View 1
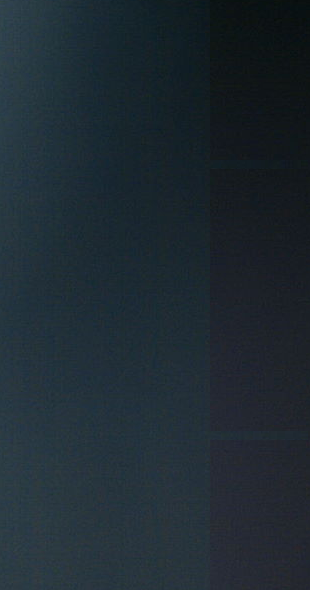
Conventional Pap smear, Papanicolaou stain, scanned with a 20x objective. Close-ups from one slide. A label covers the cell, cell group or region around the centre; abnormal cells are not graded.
Screening result: unsuitable for assessment
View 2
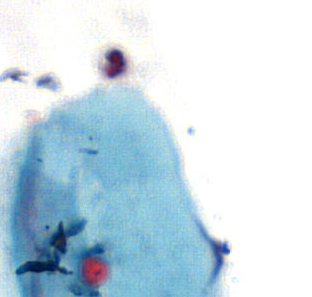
Screening result: unsuitable for assessment
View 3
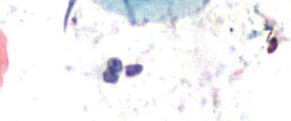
Screening result: unsuitable for assessment